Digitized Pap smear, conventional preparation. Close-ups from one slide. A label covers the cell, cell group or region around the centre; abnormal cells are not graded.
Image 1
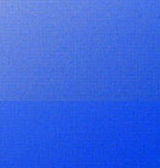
Read as not suitable for evaluation.
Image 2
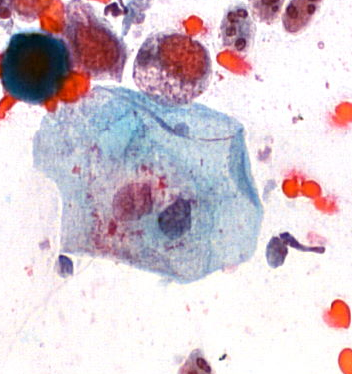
Seen here: normal, NILM.
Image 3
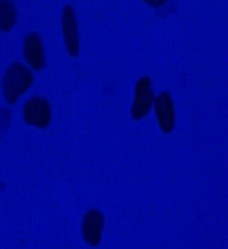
Seen here: not suitable for evaluation.
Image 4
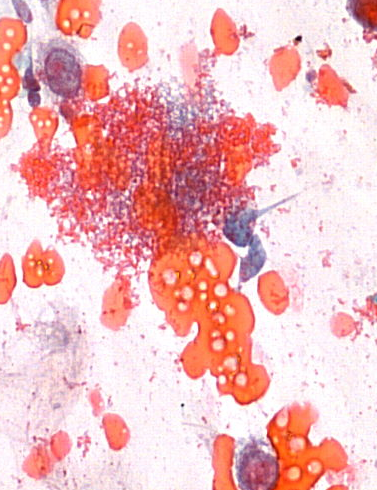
Classified as not suitable for evaluation.
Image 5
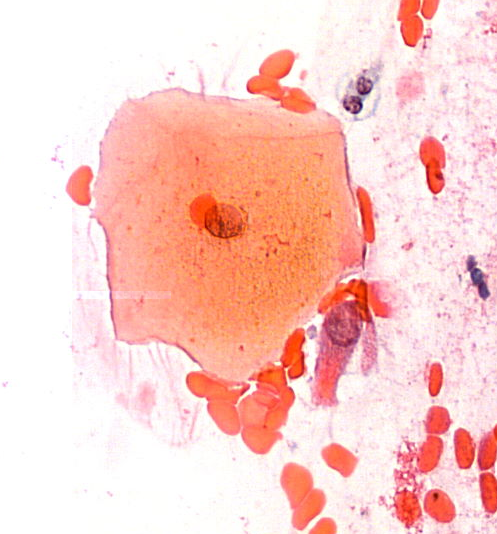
Read as normal, NILM.